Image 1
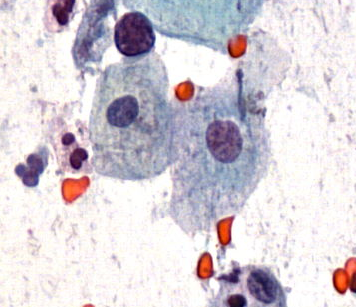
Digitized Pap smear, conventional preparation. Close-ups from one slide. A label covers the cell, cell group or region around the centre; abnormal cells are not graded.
{"screening_result": "normal cells (NILM)"}
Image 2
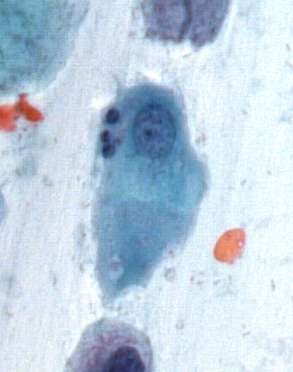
{"screening_result": "normal cells (NILM)"}
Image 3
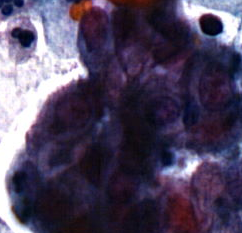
{"screening_result": "abnormal cells (epithelial cell abnormality)"}